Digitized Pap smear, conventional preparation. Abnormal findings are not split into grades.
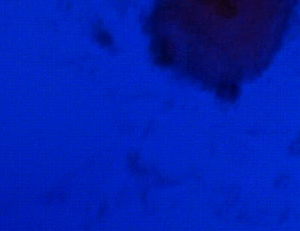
Seen here: not interpretable.